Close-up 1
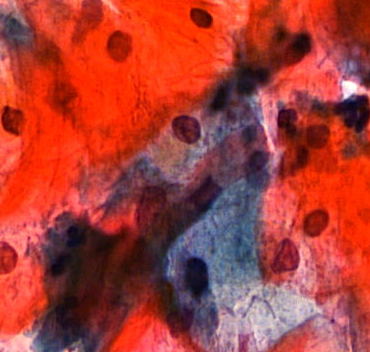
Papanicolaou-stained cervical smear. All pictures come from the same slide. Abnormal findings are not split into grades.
Interpretation: negative for intraepithelial lesion or malignancy (NILM).
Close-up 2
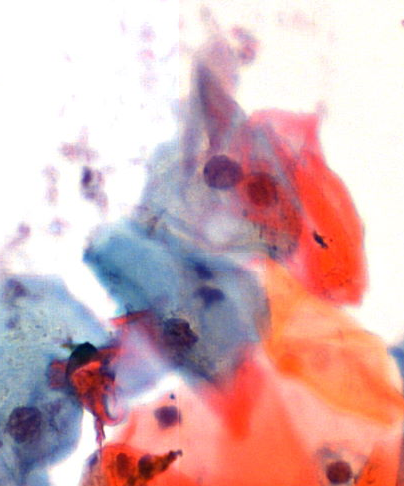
Read as not suitable for evaluation.
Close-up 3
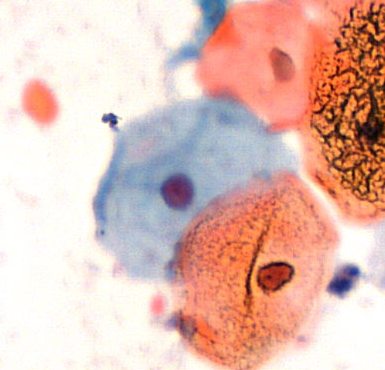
Classified as negative for intraepithelial lesion or malignancy (NILM).
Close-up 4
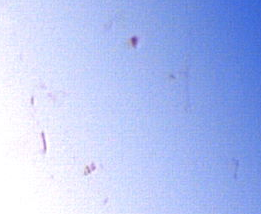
Classified as not suitable for evaluation.
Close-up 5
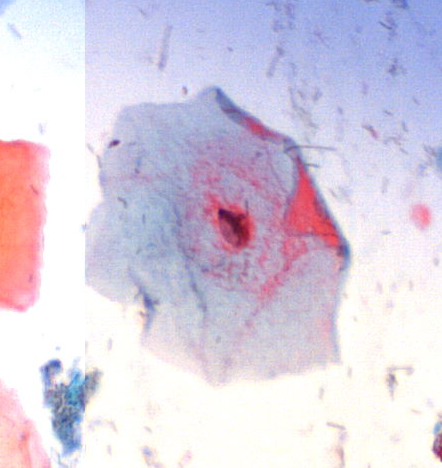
Interpretation: negative for intraepithelial lesion or malignancy (NILM).